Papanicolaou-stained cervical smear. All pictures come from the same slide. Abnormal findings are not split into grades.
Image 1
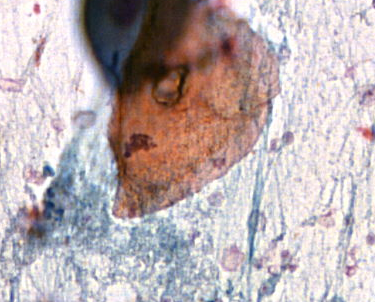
Read as not suitable for evaluation.
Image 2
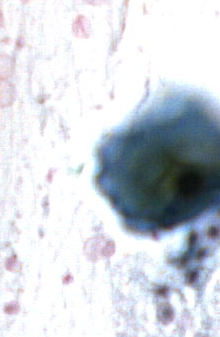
Classified as not suitable for evaluation.